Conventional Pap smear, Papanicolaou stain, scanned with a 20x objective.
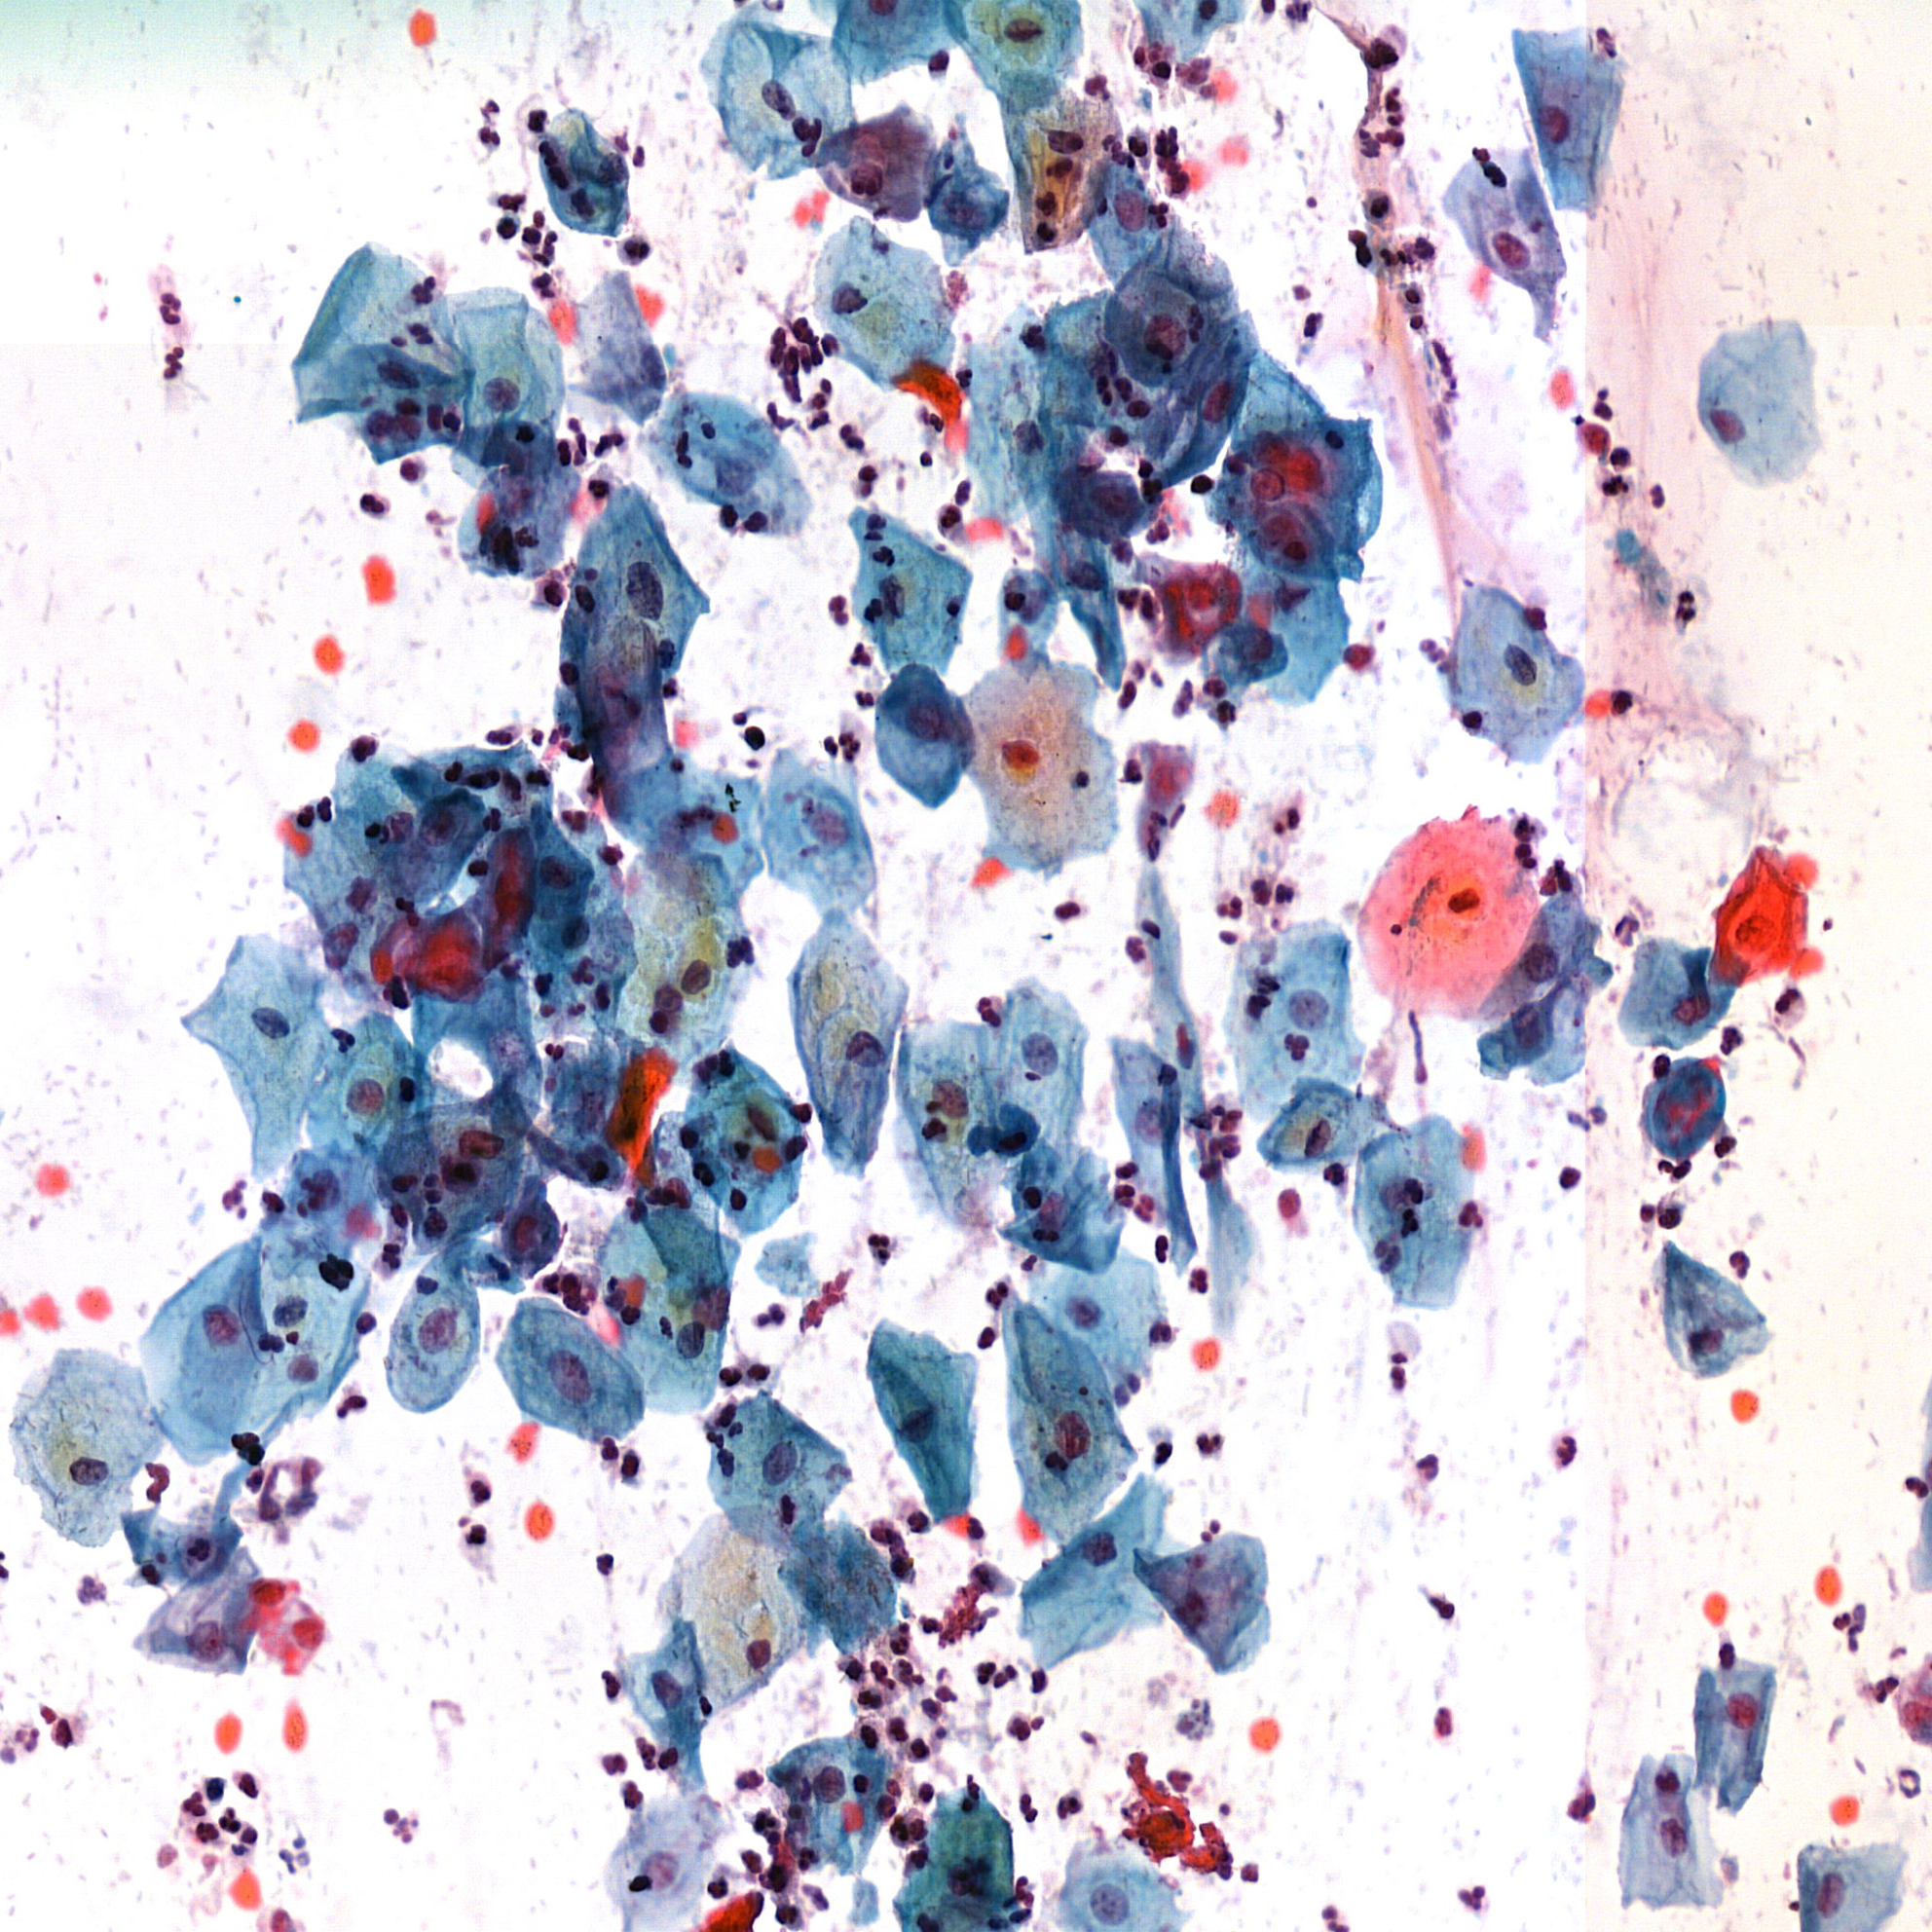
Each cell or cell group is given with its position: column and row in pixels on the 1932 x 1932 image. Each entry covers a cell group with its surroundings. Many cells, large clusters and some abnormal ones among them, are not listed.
Abnormal cells (epithelial cell abnormality): column 729, row 465; column 412, row 851
Negative for intraepithelial lesion or malignancy (NILM): column 1570, row 126; column 887, row 310; column 1757, row 401; column 1513, row 672; column 1482, row 948; column 1685, row 994; column 919, row 1425; column 838, row 1808; column 663, row 1865; column 957, row 1866; column 1119, row 1894; column 1870, row 1894